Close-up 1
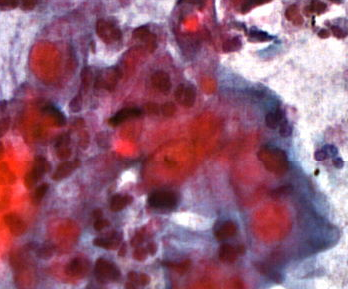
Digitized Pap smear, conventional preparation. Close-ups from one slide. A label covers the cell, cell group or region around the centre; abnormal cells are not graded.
{"screening_result": "not interpretable"}
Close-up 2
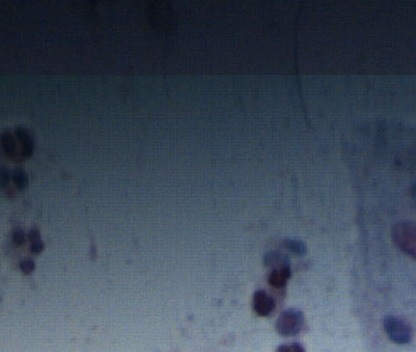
{"screening_result": "not interpretable"}
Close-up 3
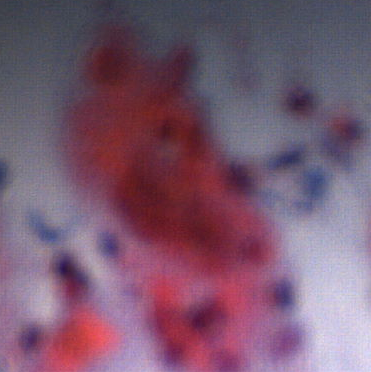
{"screening_result": "not interpretable"}
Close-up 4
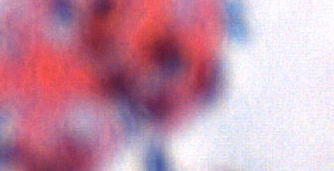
{"screening_result": "not interpretable"}
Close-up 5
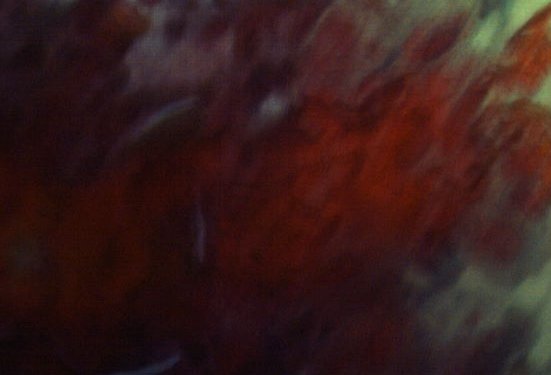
{"screening_result": "not interpretable"}
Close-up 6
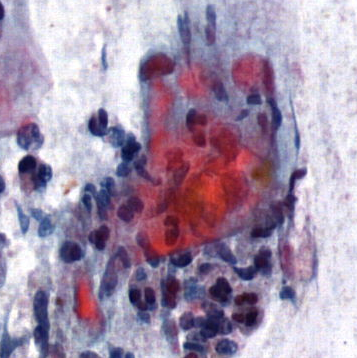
{"screening_result": "abnormal cells (epithelial cell abnormality)"}
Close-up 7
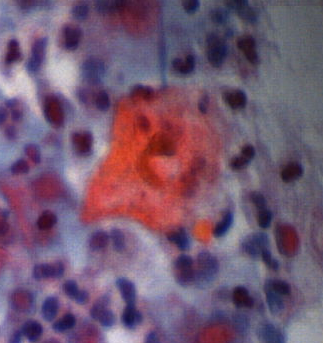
{"screening_result": "not interpretable"}
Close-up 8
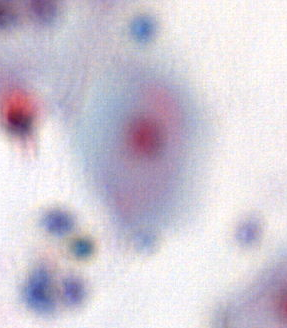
{"screening_result": "not interpretable"}